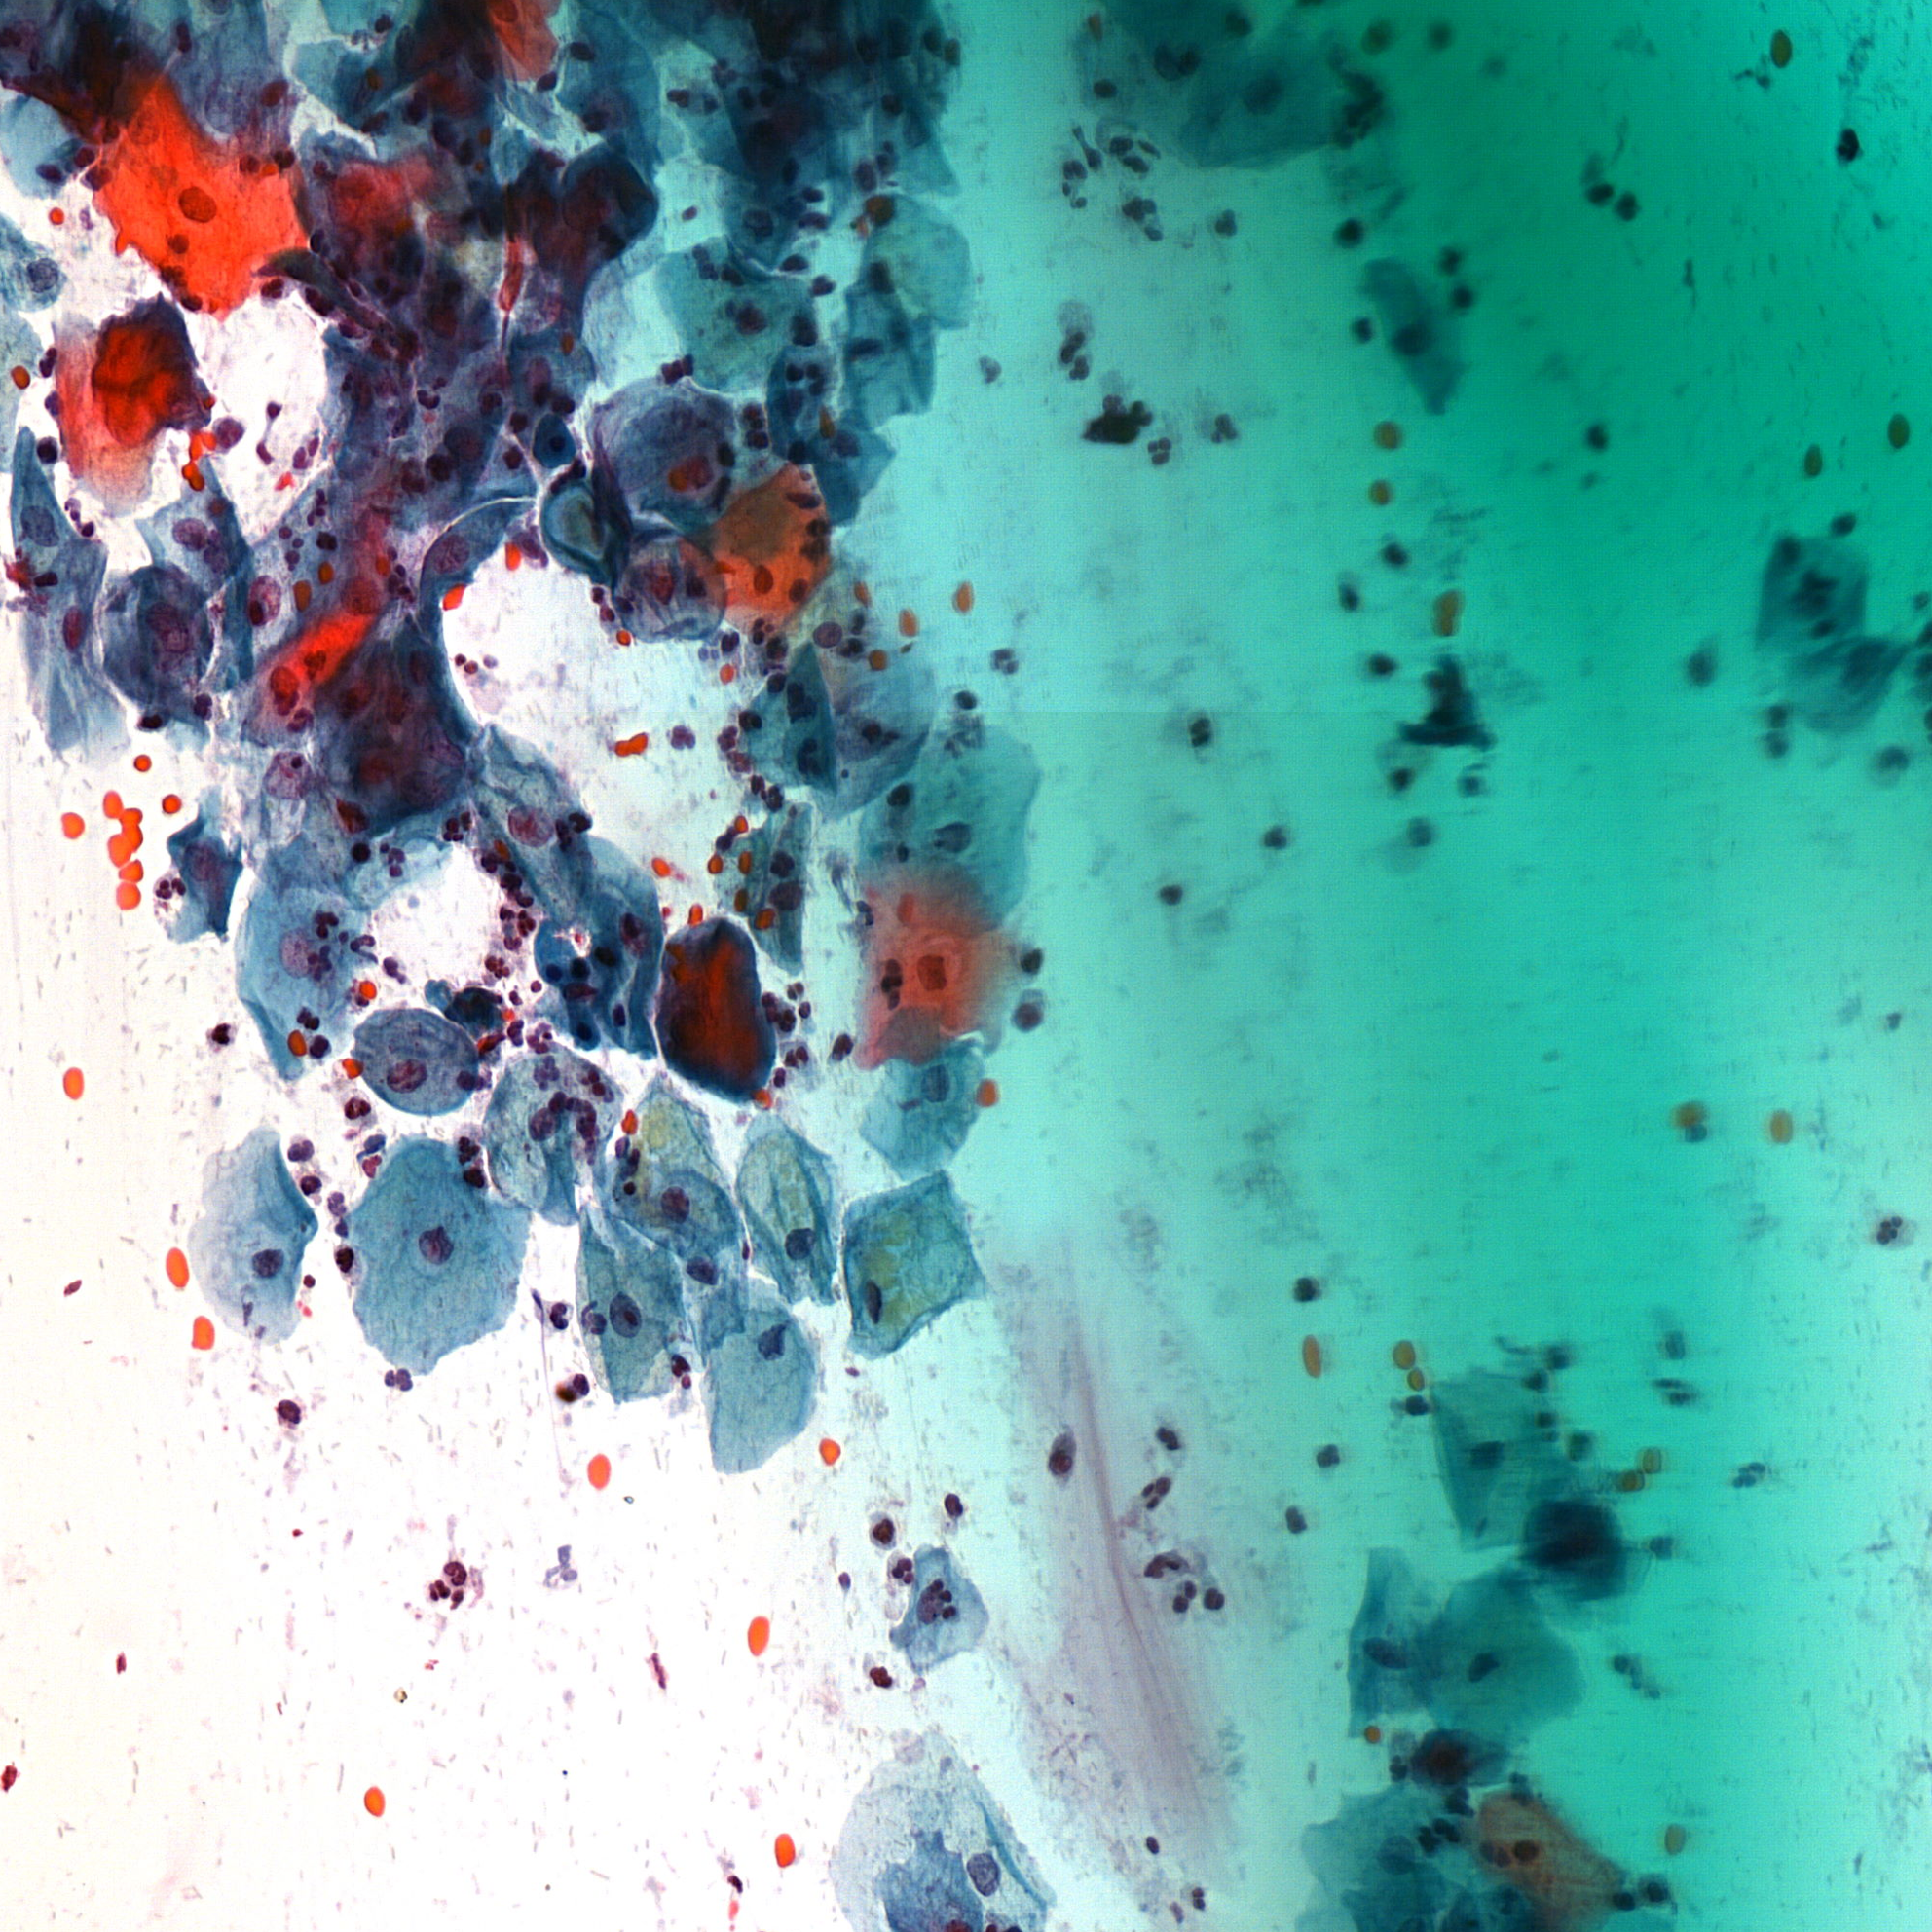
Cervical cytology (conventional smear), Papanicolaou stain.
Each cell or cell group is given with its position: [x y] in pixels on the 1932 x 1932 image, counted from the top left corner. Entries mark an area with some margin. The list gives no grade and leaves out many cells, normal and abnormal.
Abnormal epithelial cells: [590 892]
Normal, NILM: [419 1059]; [259 1237]; [907 1262]; [933 1820]